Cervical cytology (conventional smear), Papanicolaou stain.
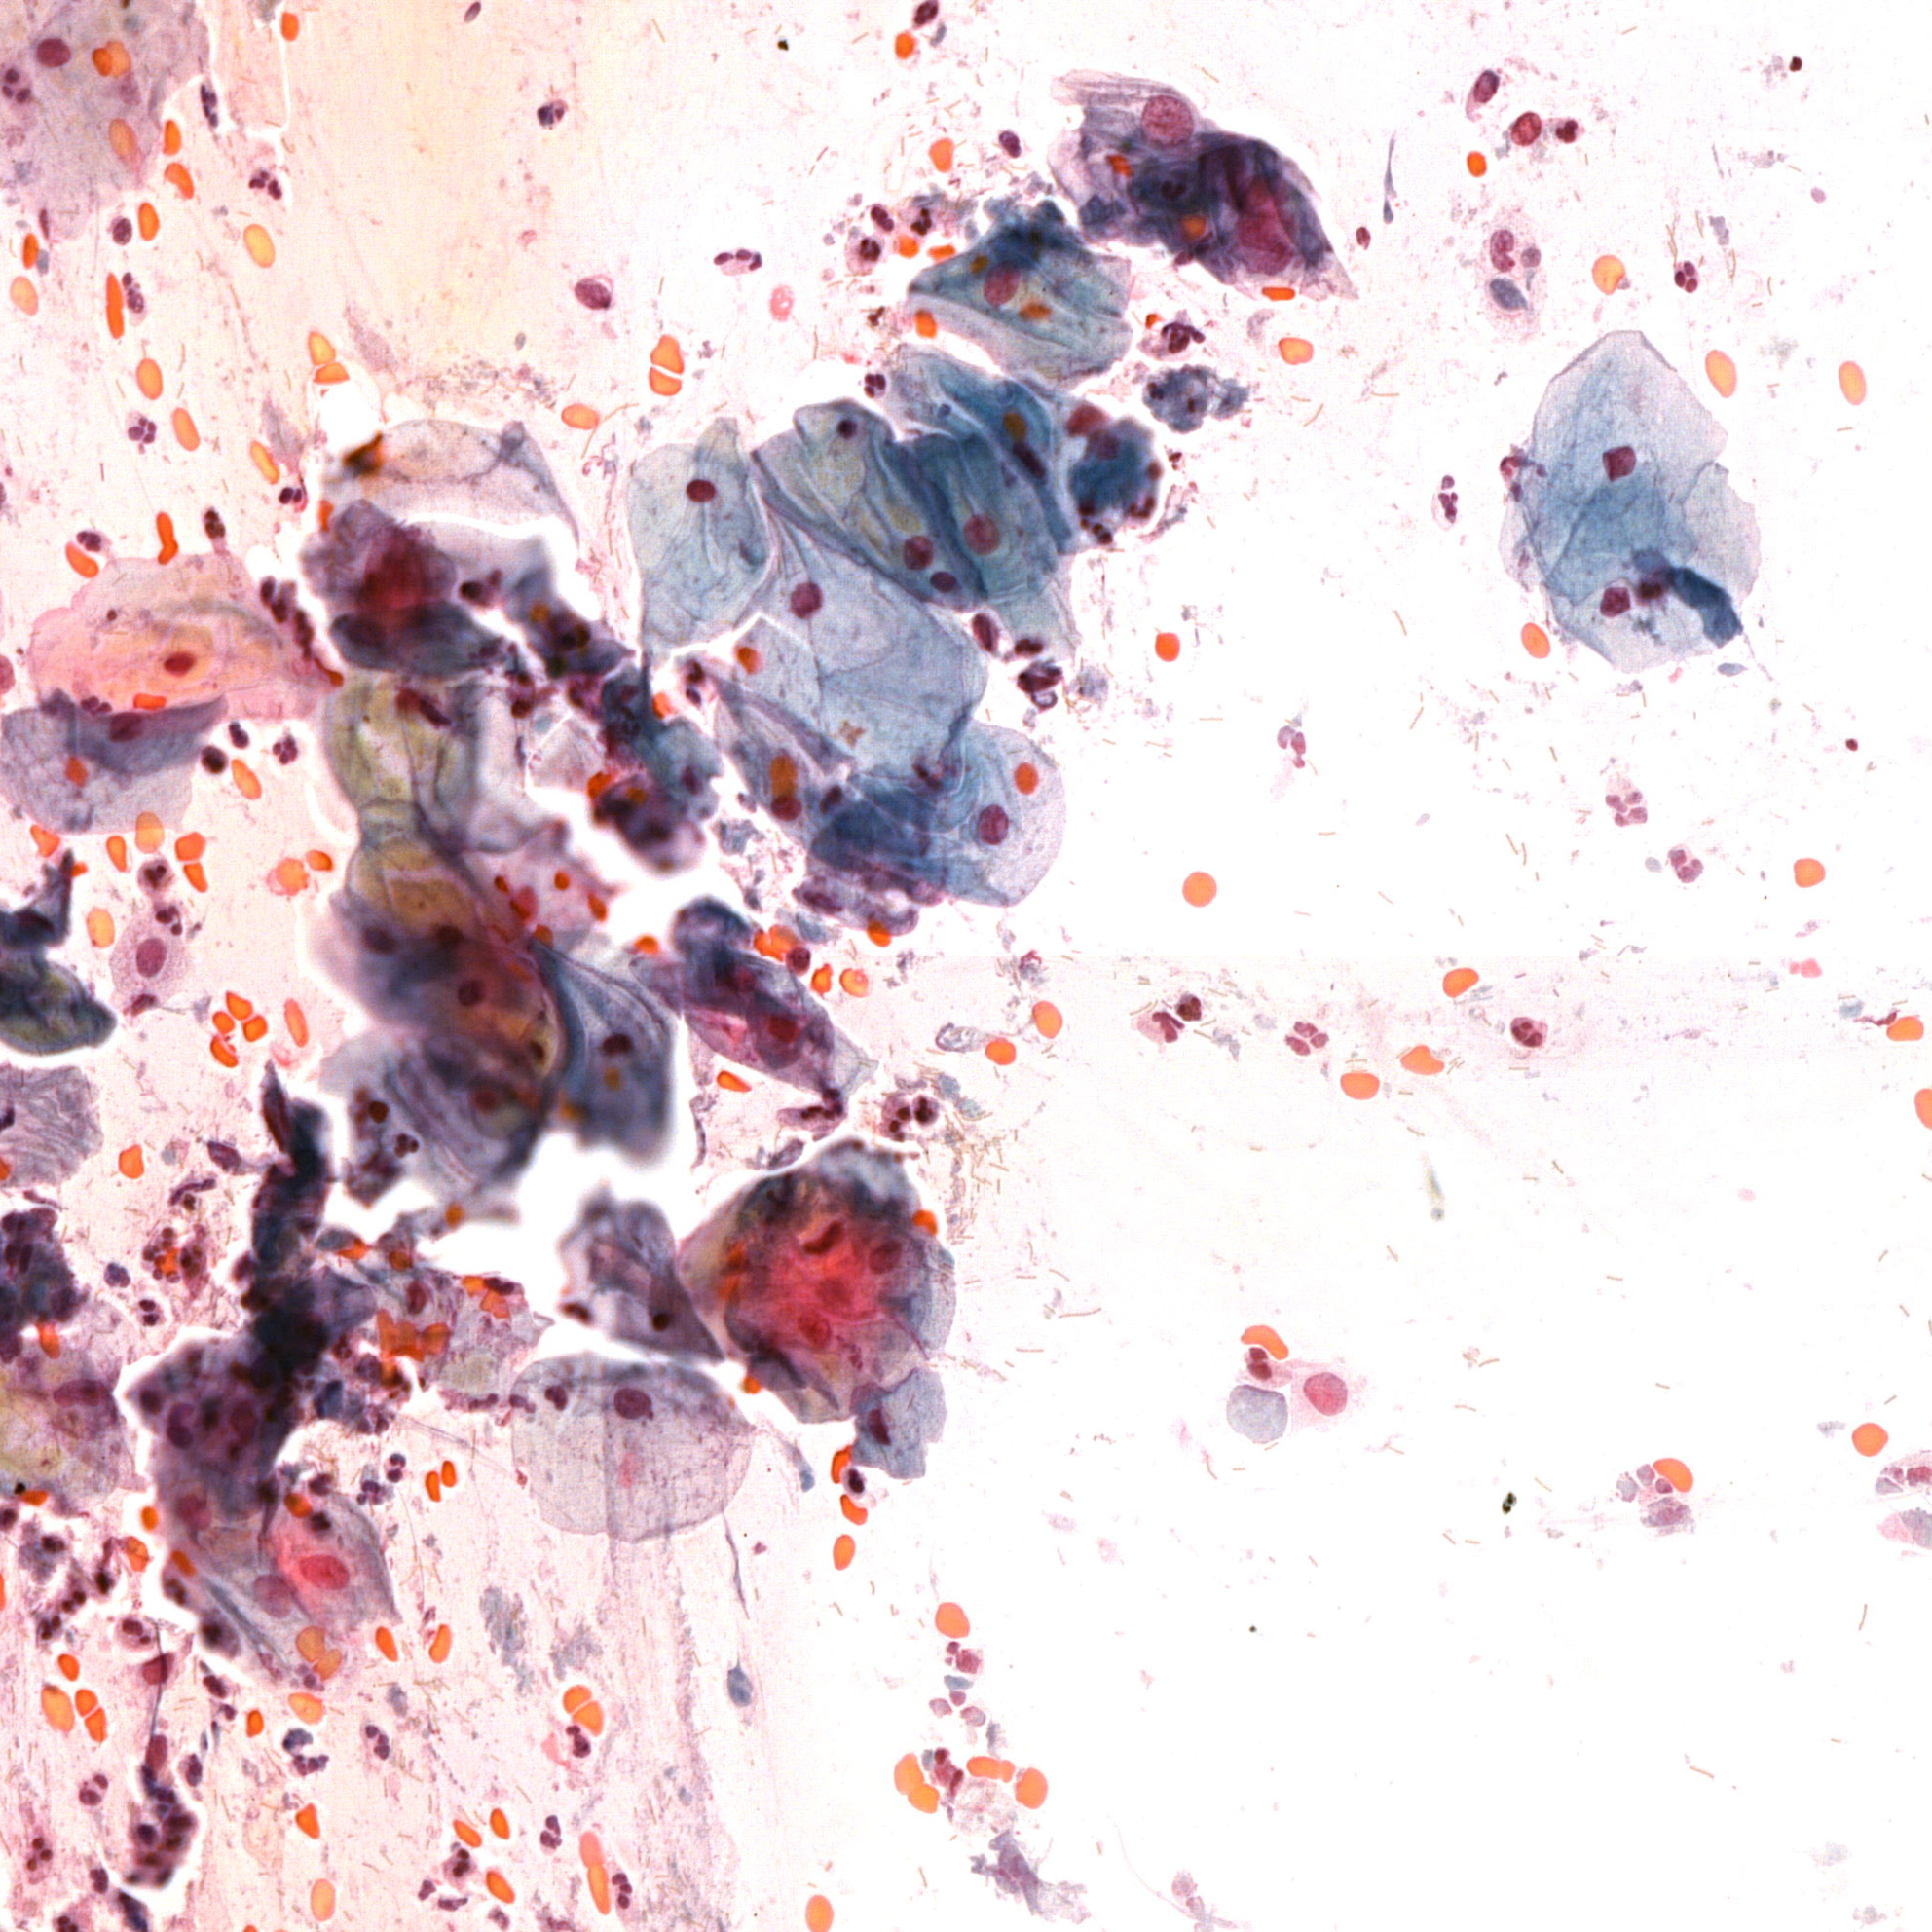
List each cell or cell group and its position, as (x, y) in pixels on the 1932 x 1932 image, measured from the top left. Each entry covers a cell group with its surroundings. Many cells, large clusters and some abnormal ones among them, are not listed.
- (1630, 498): negative for intraepithelial lesion or malignancy (NILM)
- (196, 694): negative for intraepithelial lesion or malignancy (NILM)
- (920, 761): negative for intraepithelial lesion or malignancy (NILM)